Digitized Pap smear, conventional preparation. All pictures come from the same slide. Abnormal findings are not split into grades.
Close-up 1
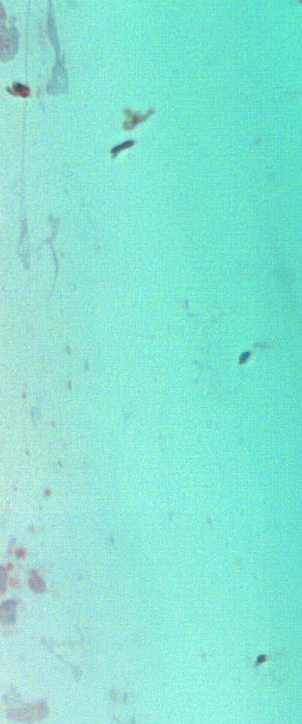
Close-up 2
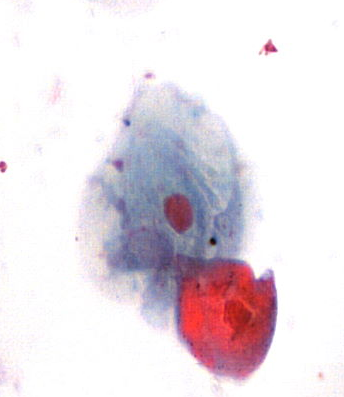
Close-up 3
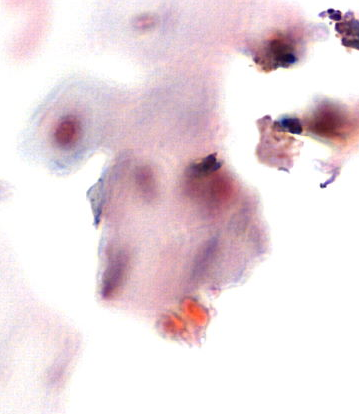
Close-up 1: unsuitable for assessment
Close-up 2: normal, NILM
Close-up 3: unsuitable for assessment